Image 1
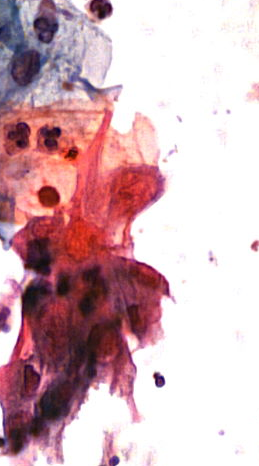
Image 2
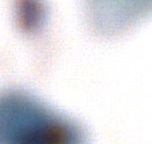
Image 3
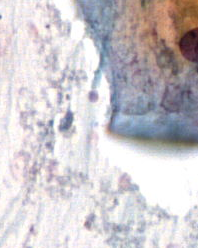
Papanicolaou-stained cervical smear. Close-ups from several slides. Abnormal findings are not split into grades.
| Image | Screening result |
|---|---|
| 1 | negative for intraepithelial lesion or malignancy (NILM) |
| 2 | not interpretable |
| 3 | not interpretable |